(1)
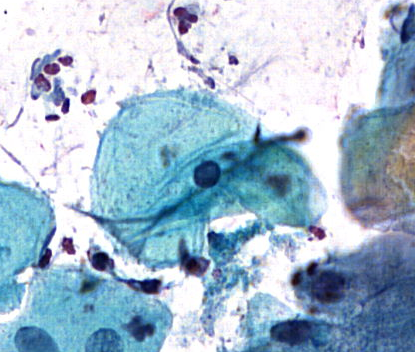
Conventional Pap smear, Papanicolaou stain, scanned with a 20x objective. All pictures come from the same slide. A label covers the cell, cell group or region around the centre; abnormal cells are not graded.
Read as normal, NILM.
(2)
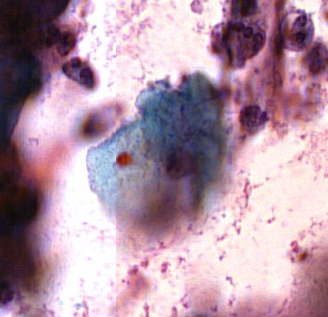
Classified as not suitable for evaluation.
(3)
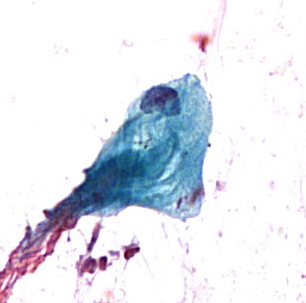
Seen here: abnormal cells (epithelial cell abnormality).
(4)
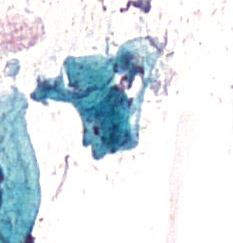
Interpretation: not suitable for evaluation.